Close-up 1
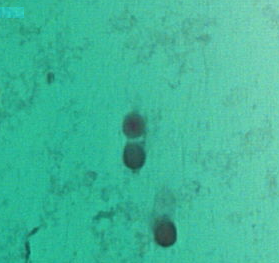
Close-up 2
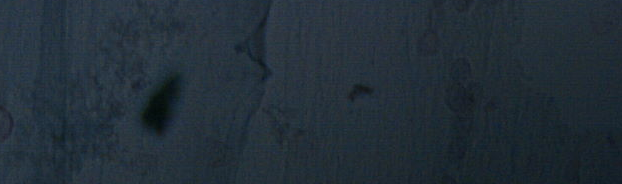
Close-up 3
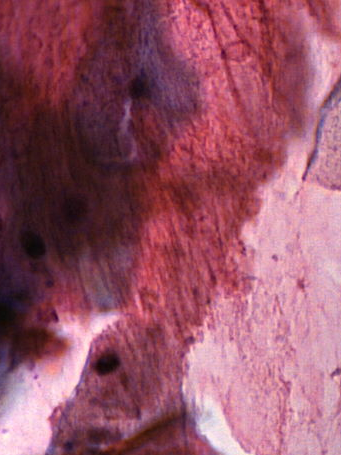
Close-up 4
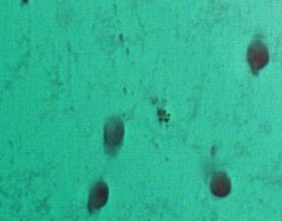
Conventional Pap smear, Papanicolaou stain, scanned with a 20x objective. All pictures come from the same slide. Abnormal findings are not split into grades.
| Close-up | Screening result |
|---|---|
| 1 | not interpretable |
| 2 | not interpretable |
| 3 | not interpretable |
| 4 | not interpretable |